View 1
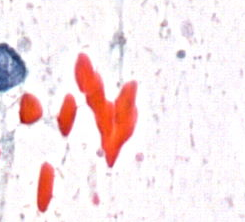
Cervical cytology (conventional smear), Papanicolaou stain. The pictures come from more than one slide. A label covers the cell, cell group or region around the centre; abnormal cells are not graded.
Read as unsuitable for assessment.
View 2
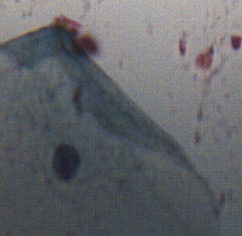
Interpretation: normal cells (NILM).
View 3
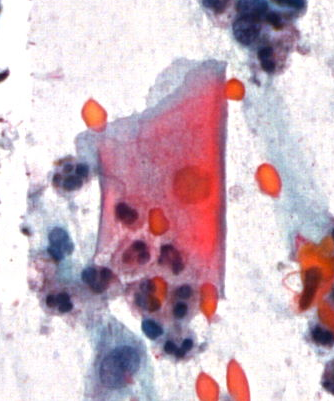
Seen here: normal cells (NILM).
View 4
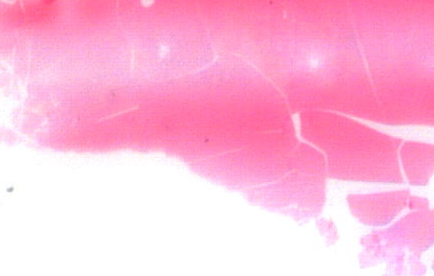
Interpretation: unsuitable for assessment.